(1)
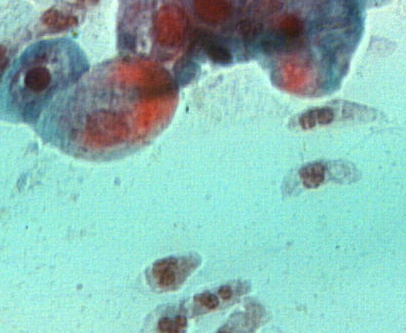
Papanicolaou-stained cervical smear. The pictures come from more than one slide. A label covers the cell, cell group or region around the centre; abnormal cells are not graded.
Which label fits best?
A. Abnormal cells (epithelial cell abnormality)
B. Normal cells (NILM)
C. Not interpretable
B. Normal cells (NILM)
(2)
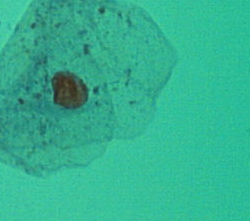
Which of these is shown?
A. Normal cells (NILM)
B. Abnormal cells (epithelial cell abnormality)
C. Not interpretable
A. Normal cells (NILM)
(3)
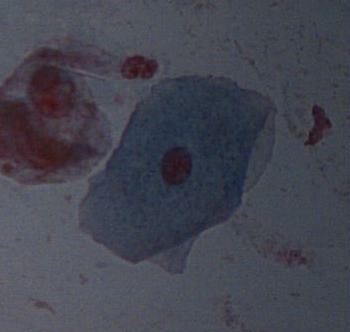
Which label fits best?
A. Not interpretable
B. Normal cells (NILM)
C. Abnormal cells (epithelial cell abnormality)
C. Abnormal cells (epithelial cell abnormality)